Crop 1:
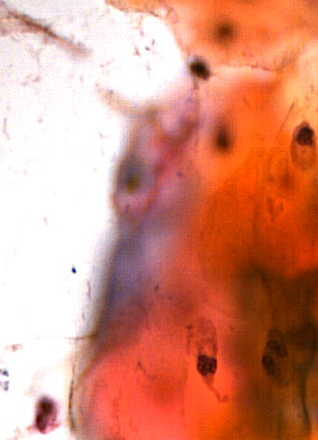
Conventional Pap smear, Papanicolaou stain, scanned with a 20x objective.
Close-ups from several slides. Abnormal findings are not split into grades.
Interpretation: unsuitable for assessment.
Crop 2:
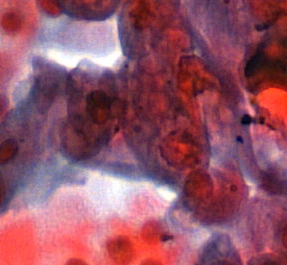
Seen here: abnormal cells (epithelial cell abnormality).
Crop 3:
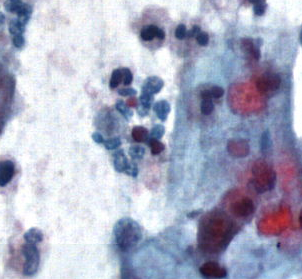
Interpretation: unsuitable for assessment.
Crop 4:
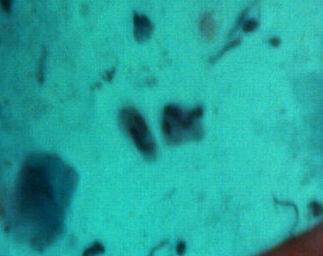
Unsuitable for assessment.
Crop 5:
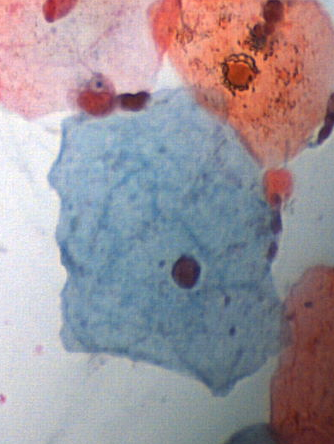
Read as normal, NILM.
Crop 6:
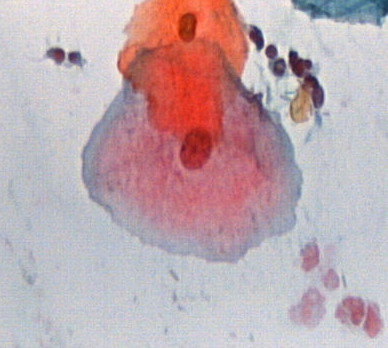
Read as normal, NILM.
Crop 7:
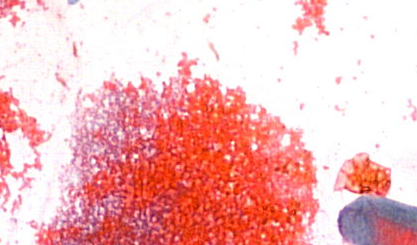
Classified as unsuitable for assessment.
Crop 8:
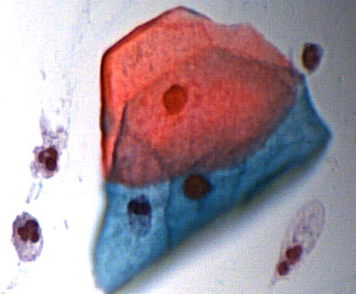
Normal, NILM.